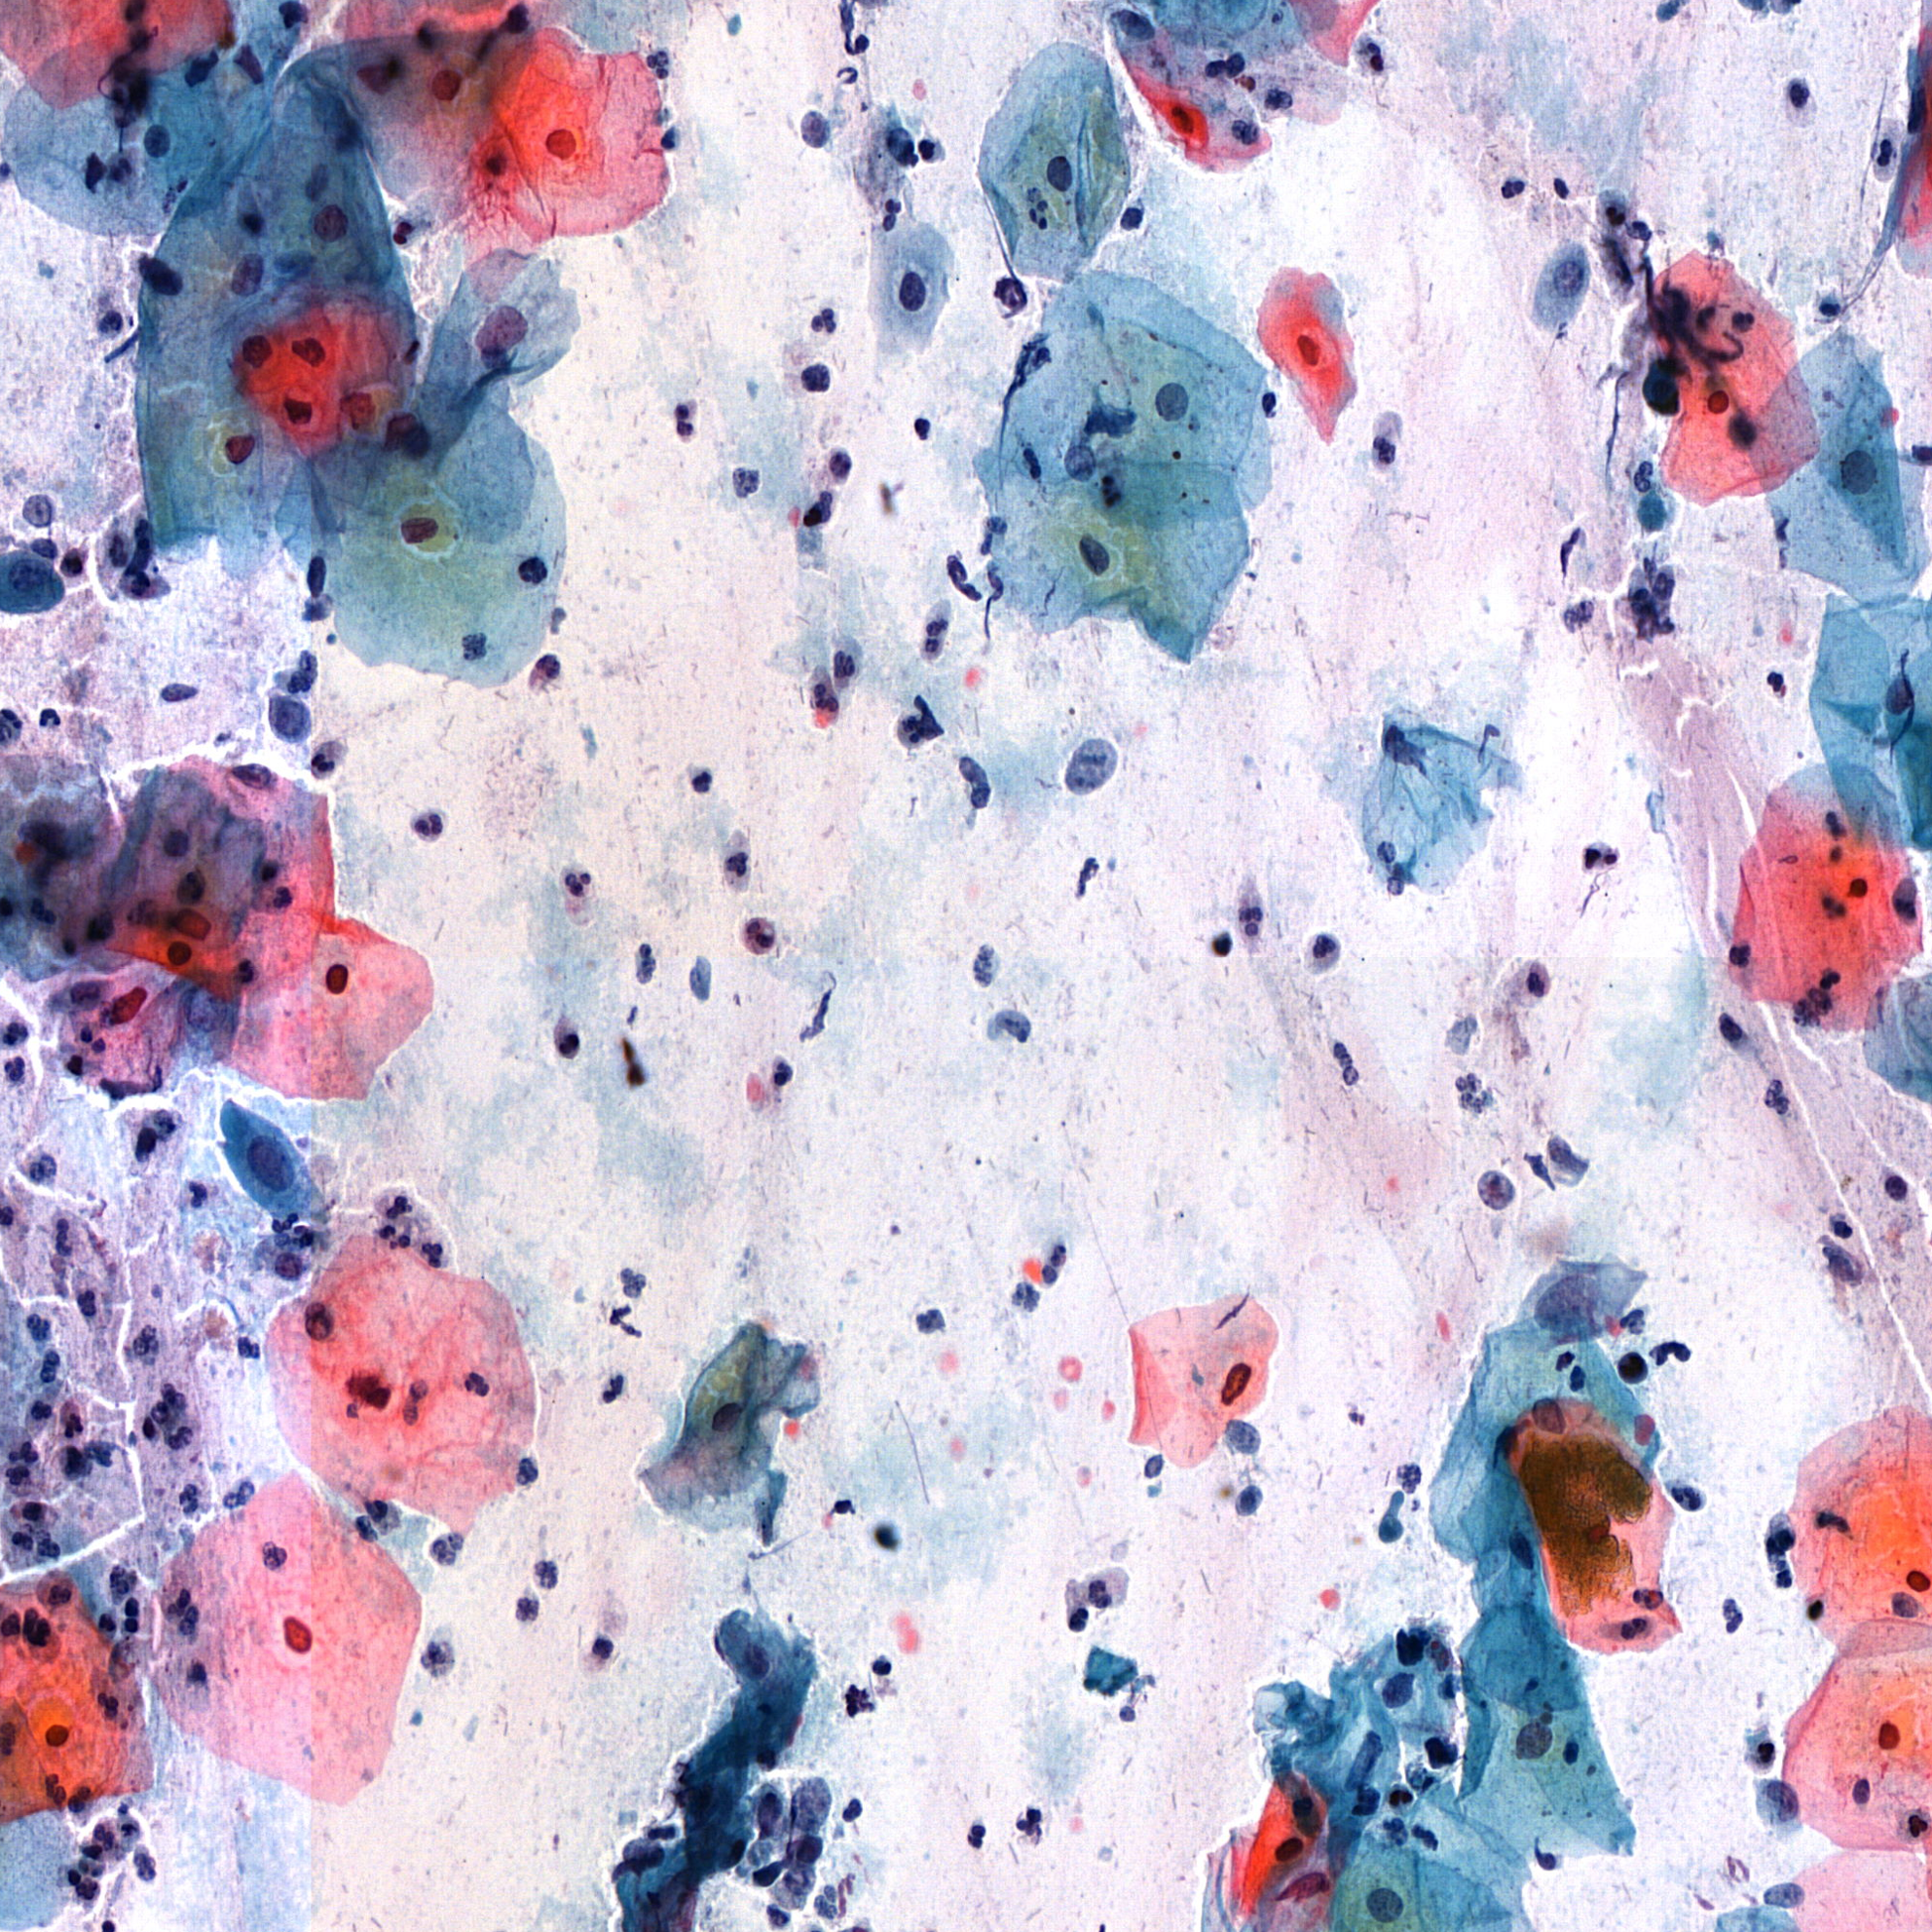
Digitized Pap smear, conventional preparation.
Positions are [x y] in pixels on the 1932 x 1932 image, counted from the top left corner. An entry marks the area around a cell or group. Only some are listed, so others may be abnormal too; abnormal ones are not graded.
Normal cells (NILM): [1057 184]; [1128 455]; [1206 1379]; [734 1430]; [298 1641]; [35 1801]